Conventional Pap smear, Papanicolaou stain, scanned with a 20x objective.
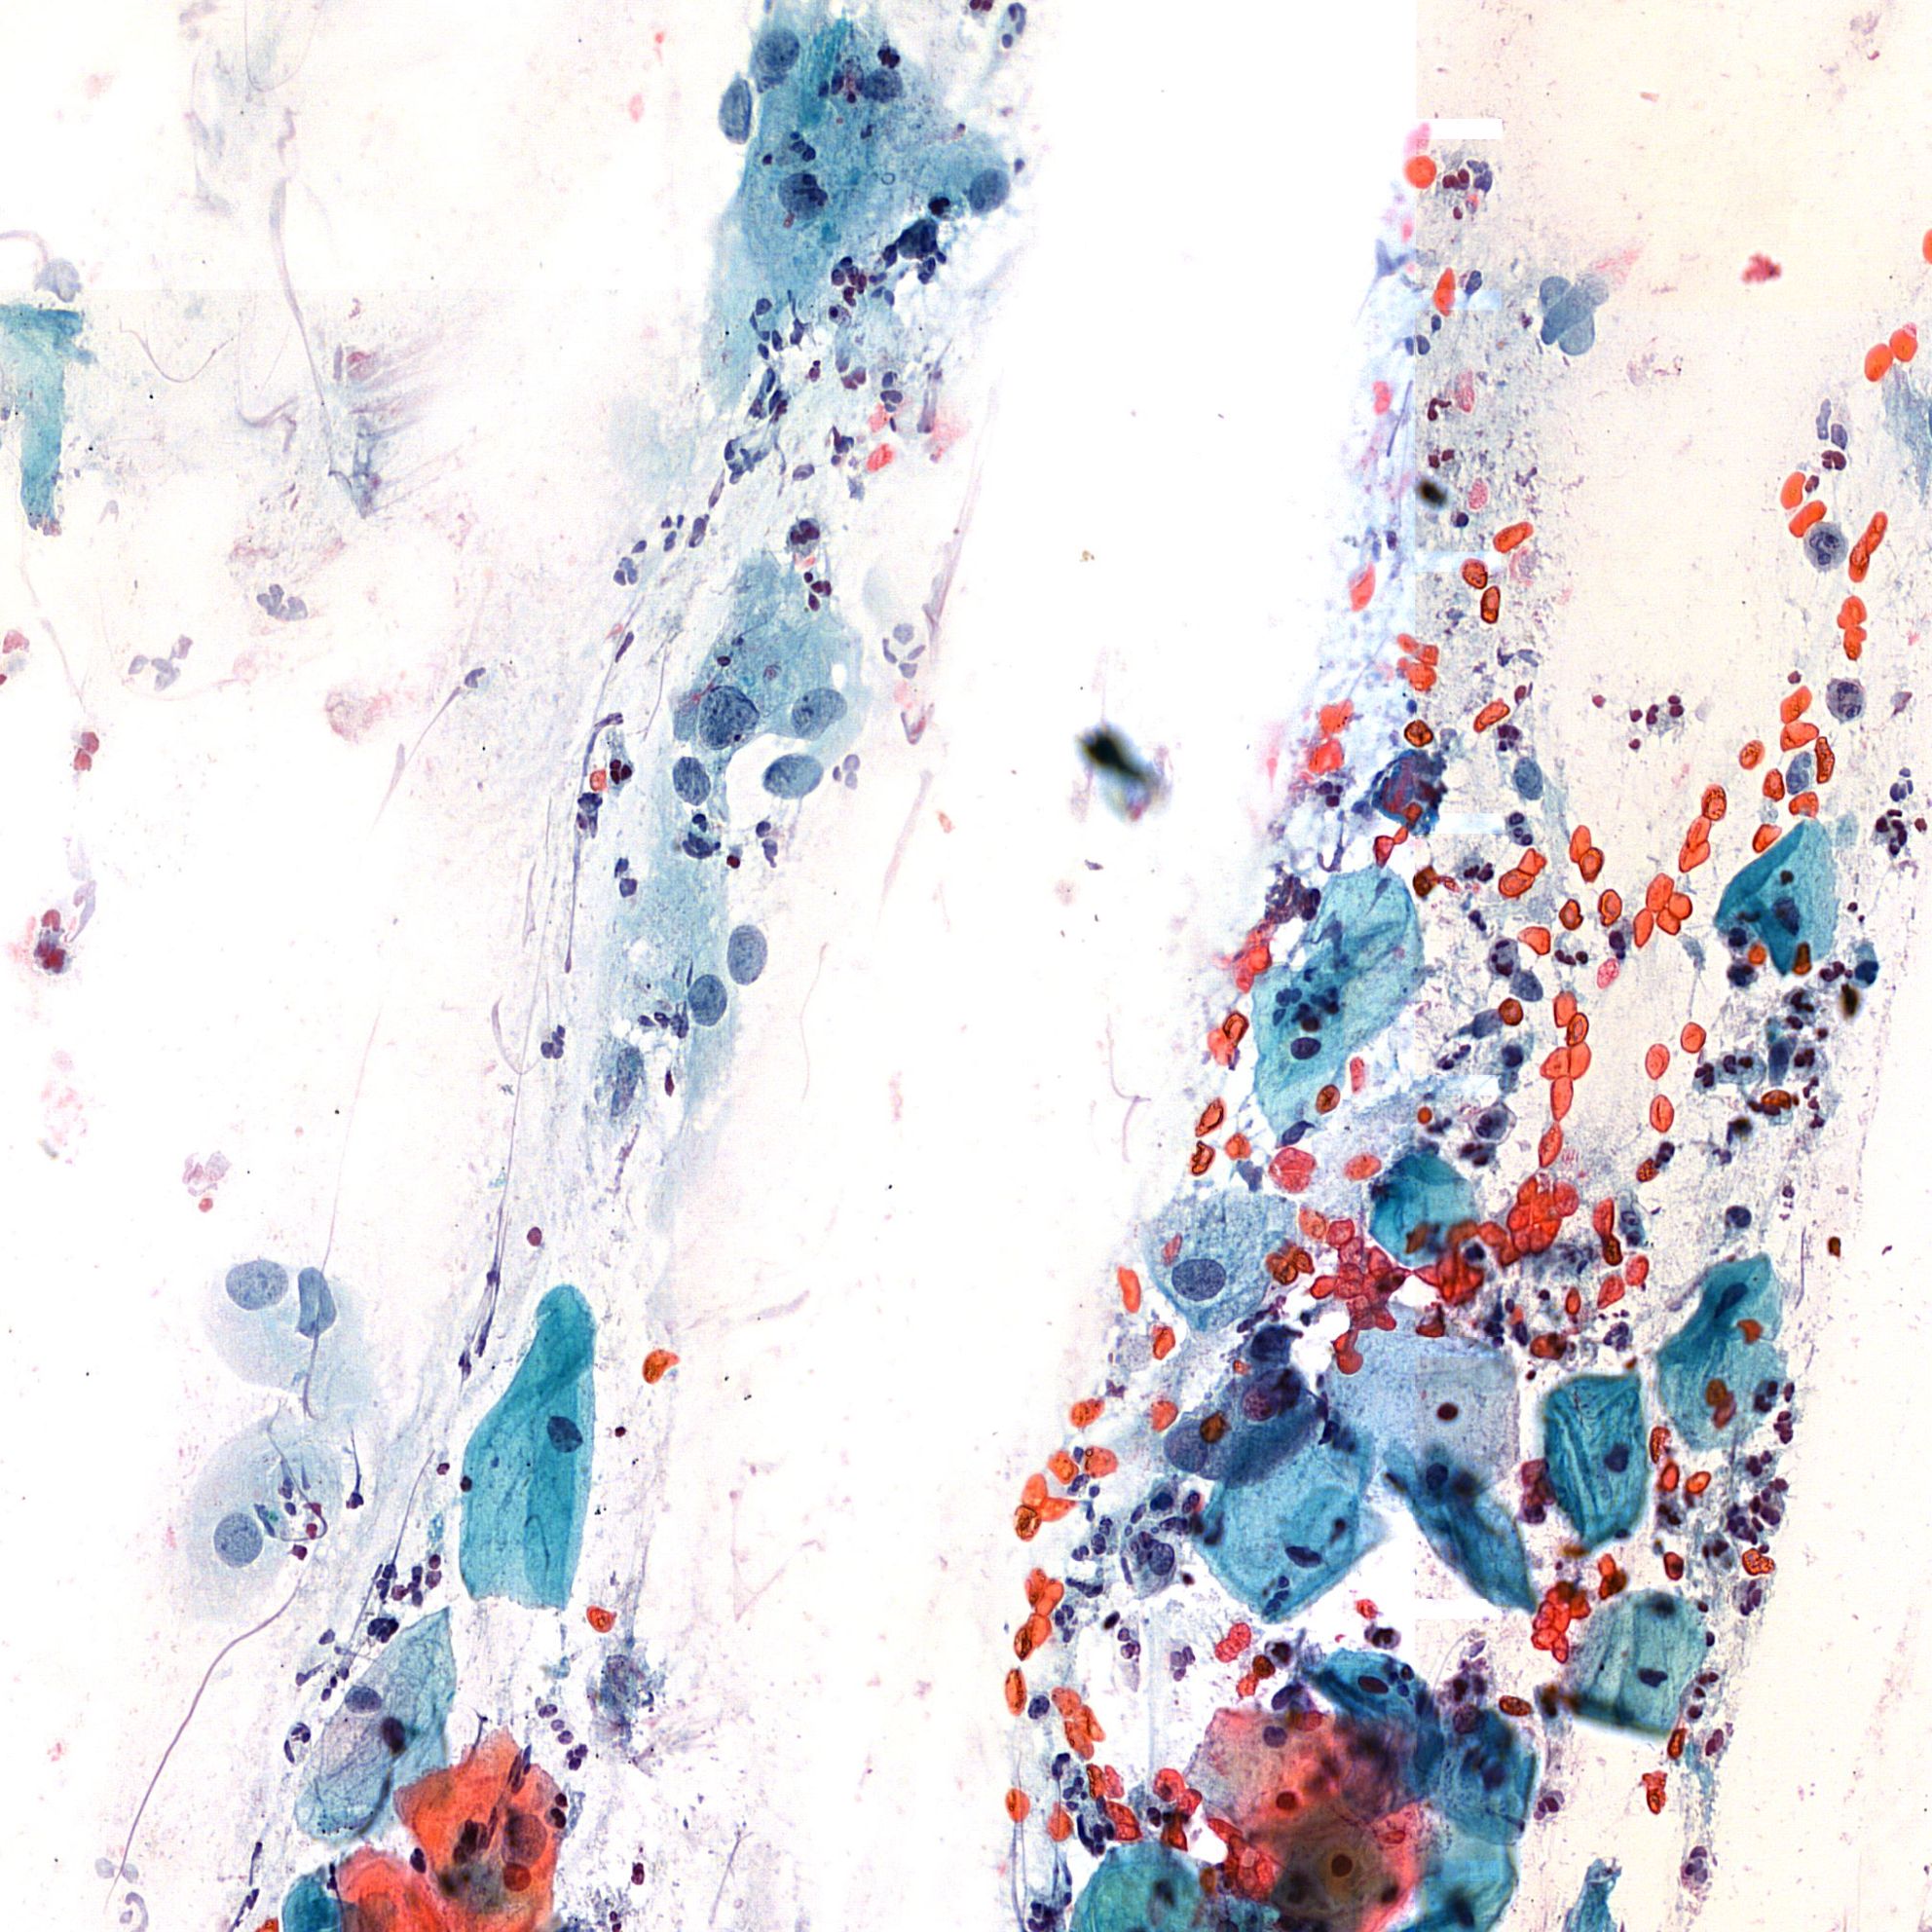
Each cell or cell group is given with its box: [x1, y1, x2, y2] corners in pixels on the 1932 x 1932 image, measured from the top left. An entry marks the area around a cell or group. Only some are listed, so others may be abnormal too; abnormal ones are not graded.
Epithelial cell abnormality: [581, 483, 929, 834]
Negative for intraepithelial lesion or malignancy (NILM): [1265, 1058, 1555, 1365]; [1452, 1286, 1752, 1637]
Not suitable for evaluation: [634, 0, 1099, 400]; [1070, 1112, 1386, 1404]